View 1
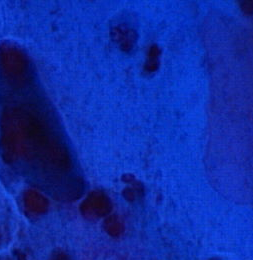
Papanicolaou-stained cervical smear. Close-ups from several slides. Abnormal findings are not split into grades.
Unsuitable for assessment.
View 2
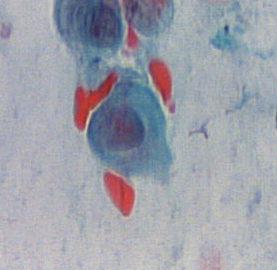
Read as no epithelial abnormality (NILM).
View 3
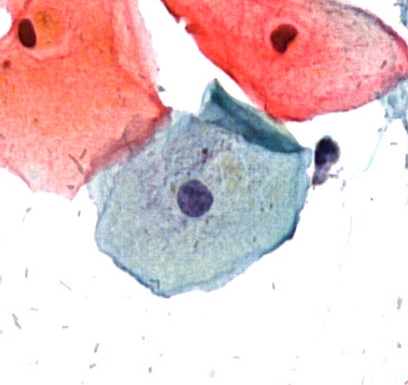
Classified as no epithelial abnormality (NILM).
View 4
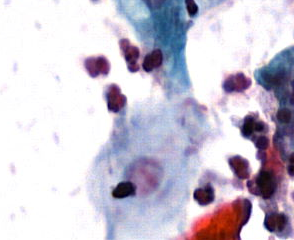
Interpretation: no epithelial abnormality (NILM).
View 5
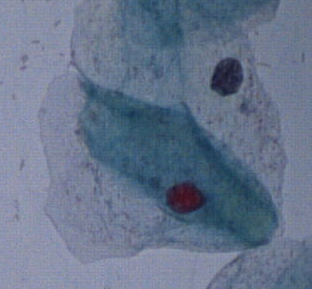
Read as no epithelial abnormality (NILM).
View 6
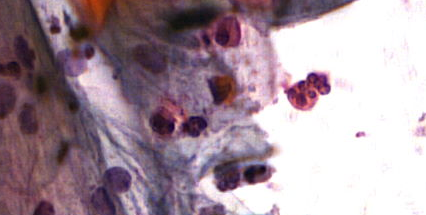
Seen here: no epithelial abnormality (NILM).